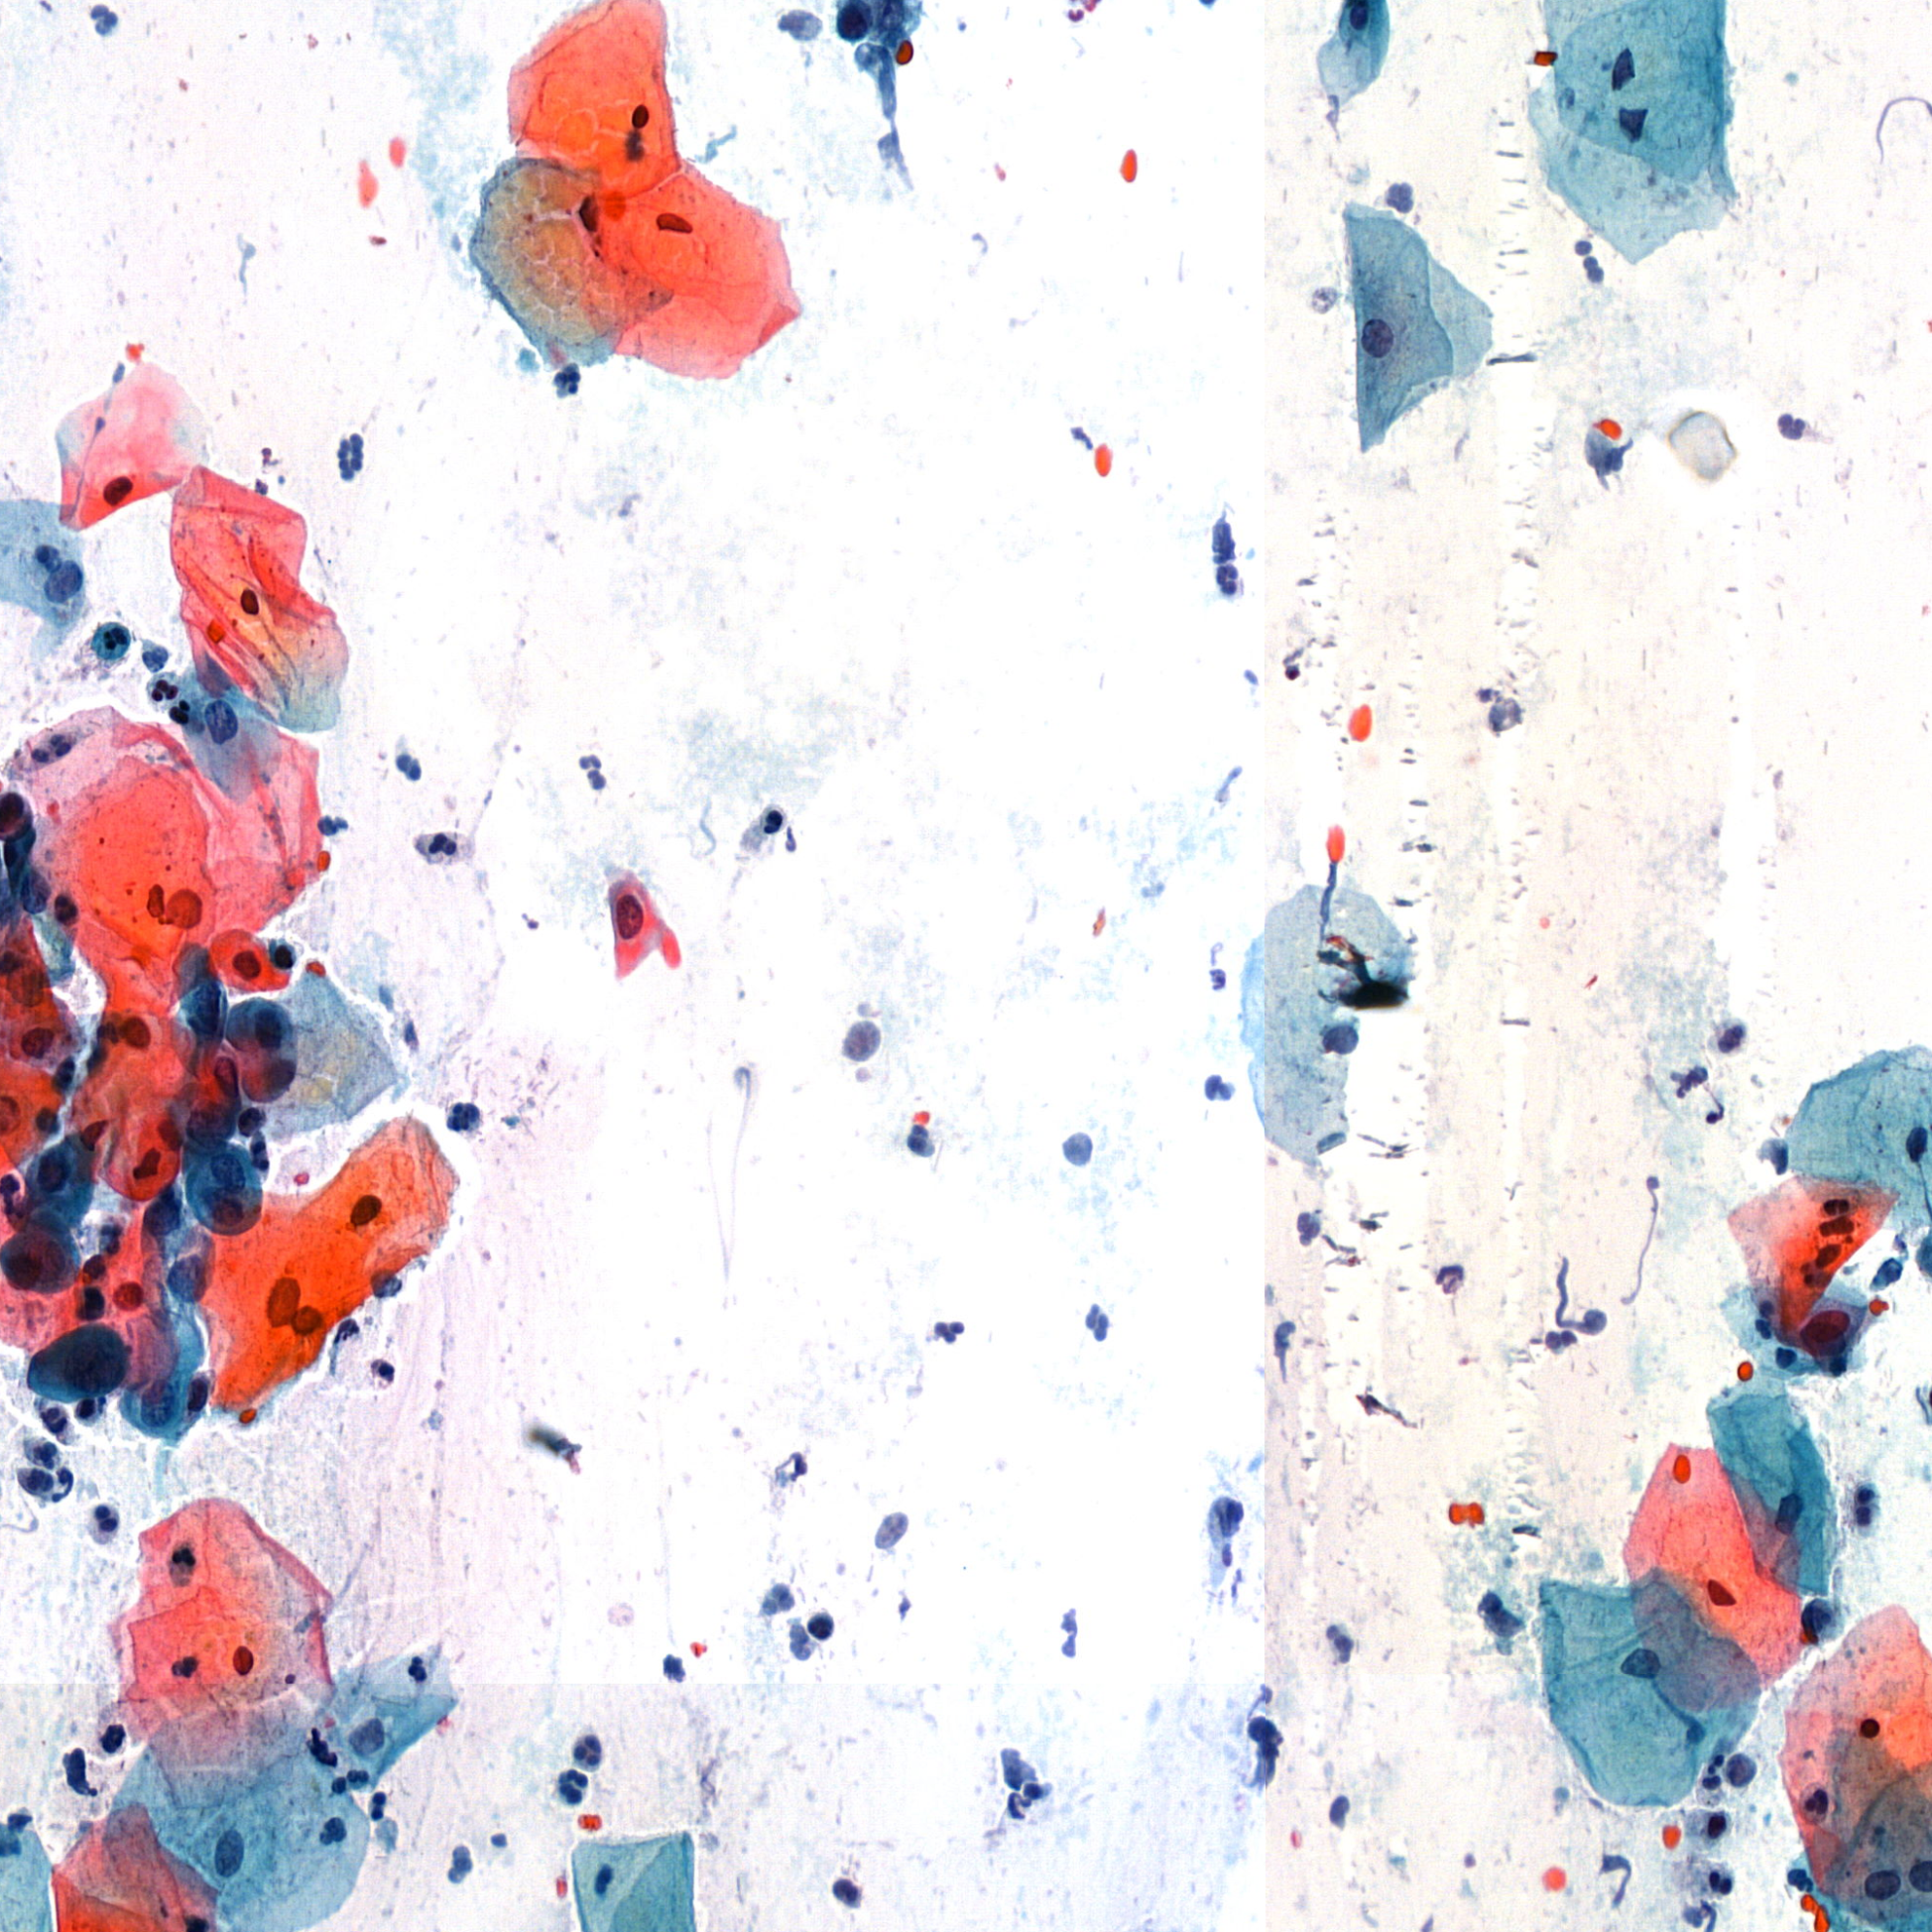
Conventional Pap smear, Papanicolaou stain, scanned with a 20x objective.
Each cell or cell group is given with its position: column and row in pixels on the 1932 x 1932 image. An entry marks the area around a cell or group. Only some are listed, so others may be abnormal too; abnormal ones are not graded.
No epithelial abnormality (NILM) at column 1637, row 173
No epithelial abnormality (NILM) at column 1415, row 320
No epithelial abnormality (NILM) at column 1773, row 1488
No epithelial abnormality (NILM) at column 1655, row 1682